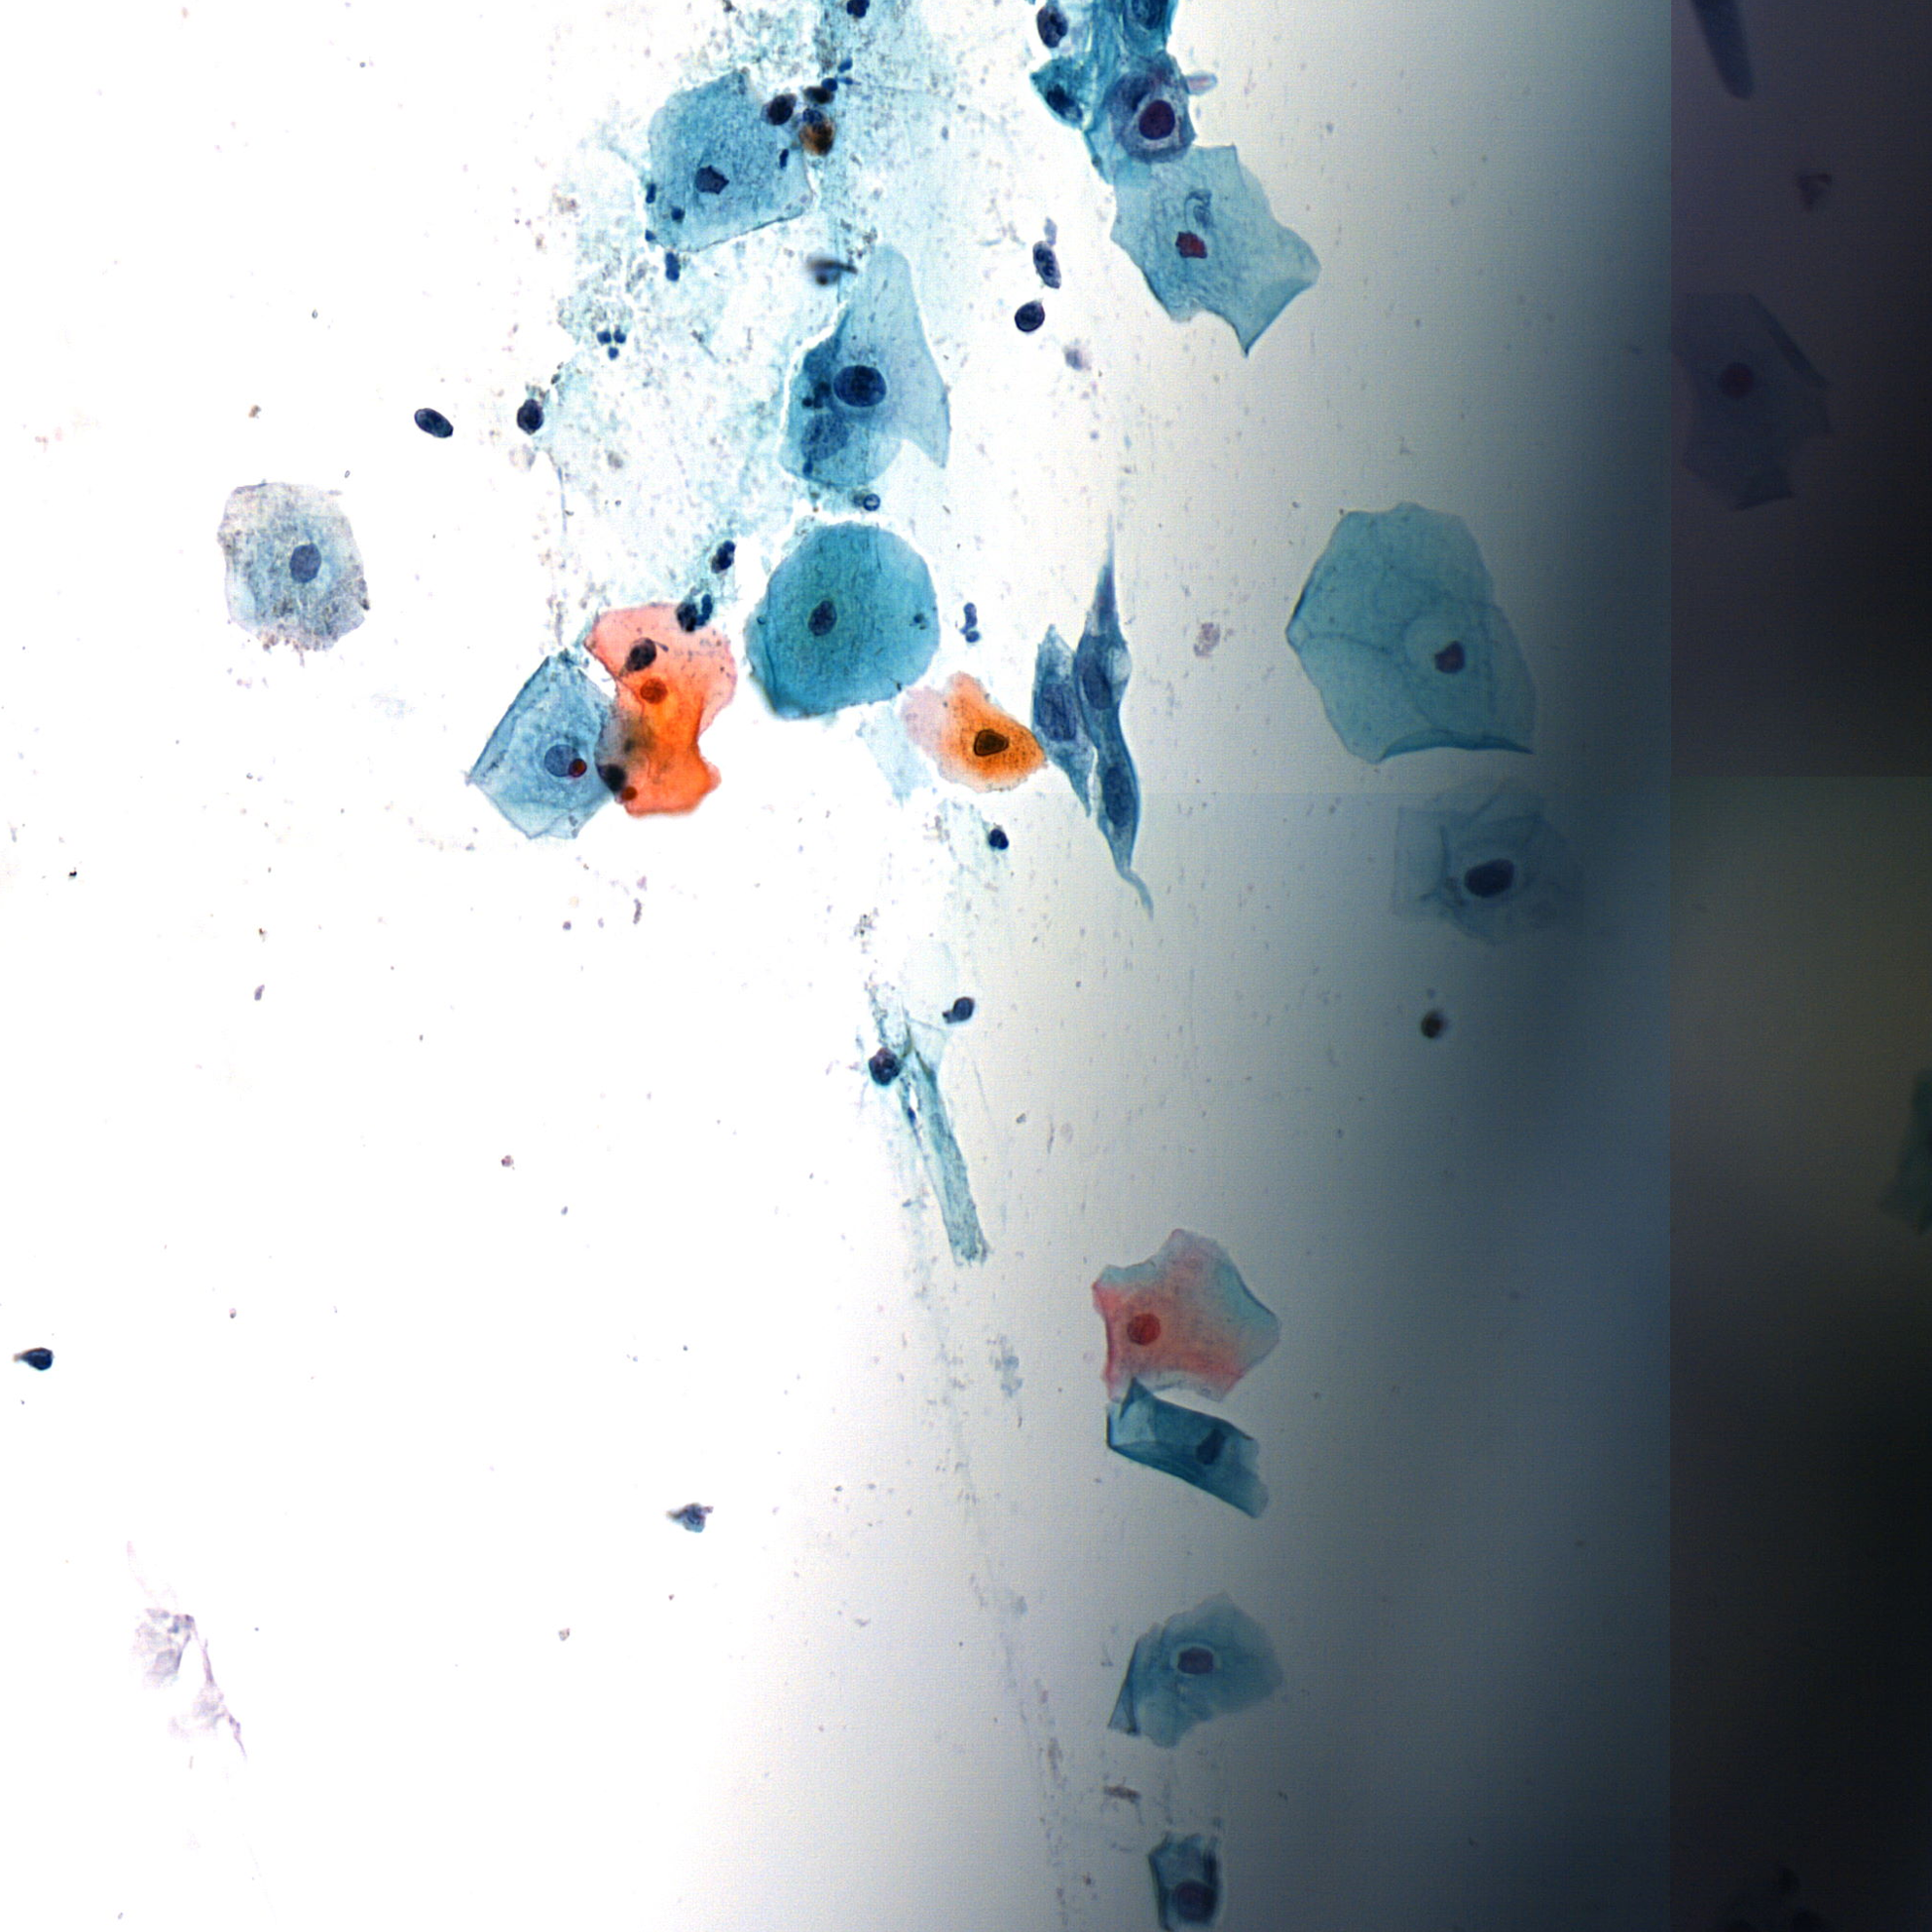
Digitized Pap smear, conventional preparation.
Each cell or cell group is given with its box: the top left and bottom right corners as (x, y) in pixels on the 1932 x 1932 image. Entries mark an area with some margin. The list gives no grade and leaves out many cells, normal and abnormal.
Abnormal epithelial cells at (698, 241), (1034, 588)
No epithelial abnormality (NILM) at (659, 441), (1026, 810)
No epithelial abnormality (NILM) at (385, 515), (819, 928)